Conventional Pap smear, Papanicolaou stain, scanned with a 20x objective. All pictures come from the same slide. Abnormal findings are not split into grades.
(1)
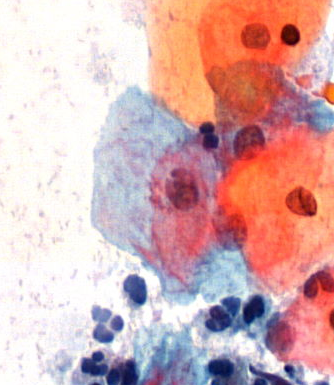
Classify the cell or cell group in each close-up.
Negative for intraepithelial lesion or malignancy (NILM).
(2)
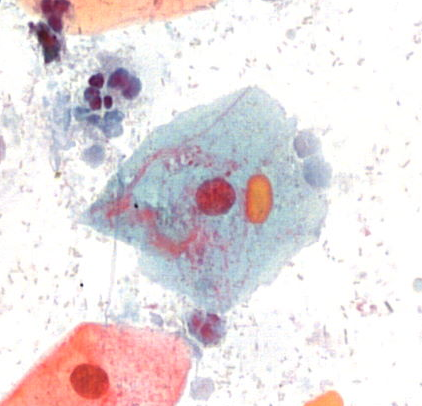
Read as negative for intraepithelial lesion or malignancy (NILM).
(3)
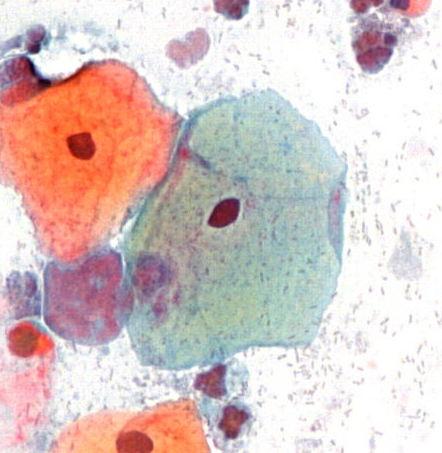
Classified as negative for intraepithelial lesion or malignancy (NILM).